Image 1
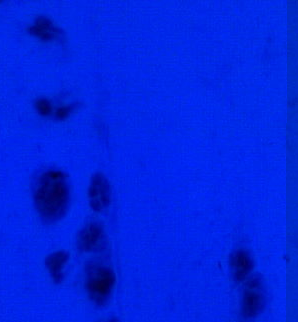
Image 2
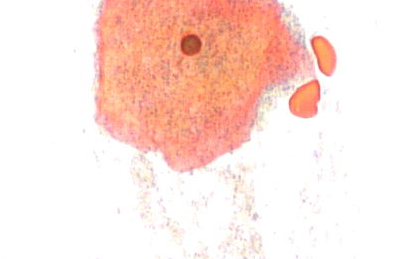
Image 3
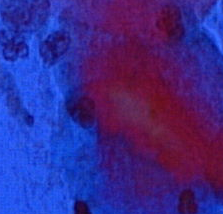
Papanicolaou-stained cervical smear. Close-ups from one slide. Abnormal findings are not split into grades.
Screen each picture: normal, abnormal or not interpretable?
Image 1: not interpretable
Image 2: not interpretable
Image 3: not interpretable